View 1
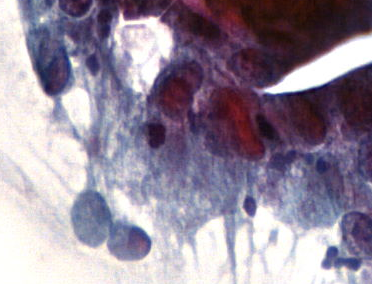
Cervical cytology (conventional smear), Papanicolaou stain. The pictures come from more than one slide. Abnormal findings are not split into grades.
{"screening_result": "abnormal cells (epithelial cell abnormality)"}
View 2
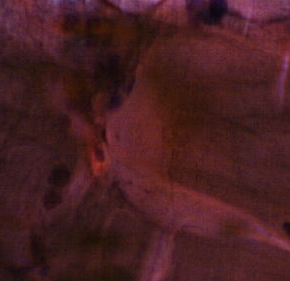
{"screening_result": "not interpretable"}
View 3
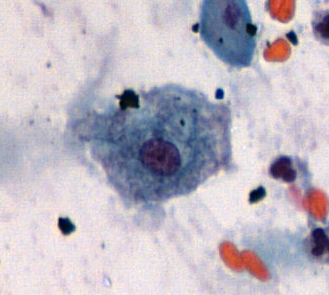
{"screening_result": "normal cells (NILM)"}